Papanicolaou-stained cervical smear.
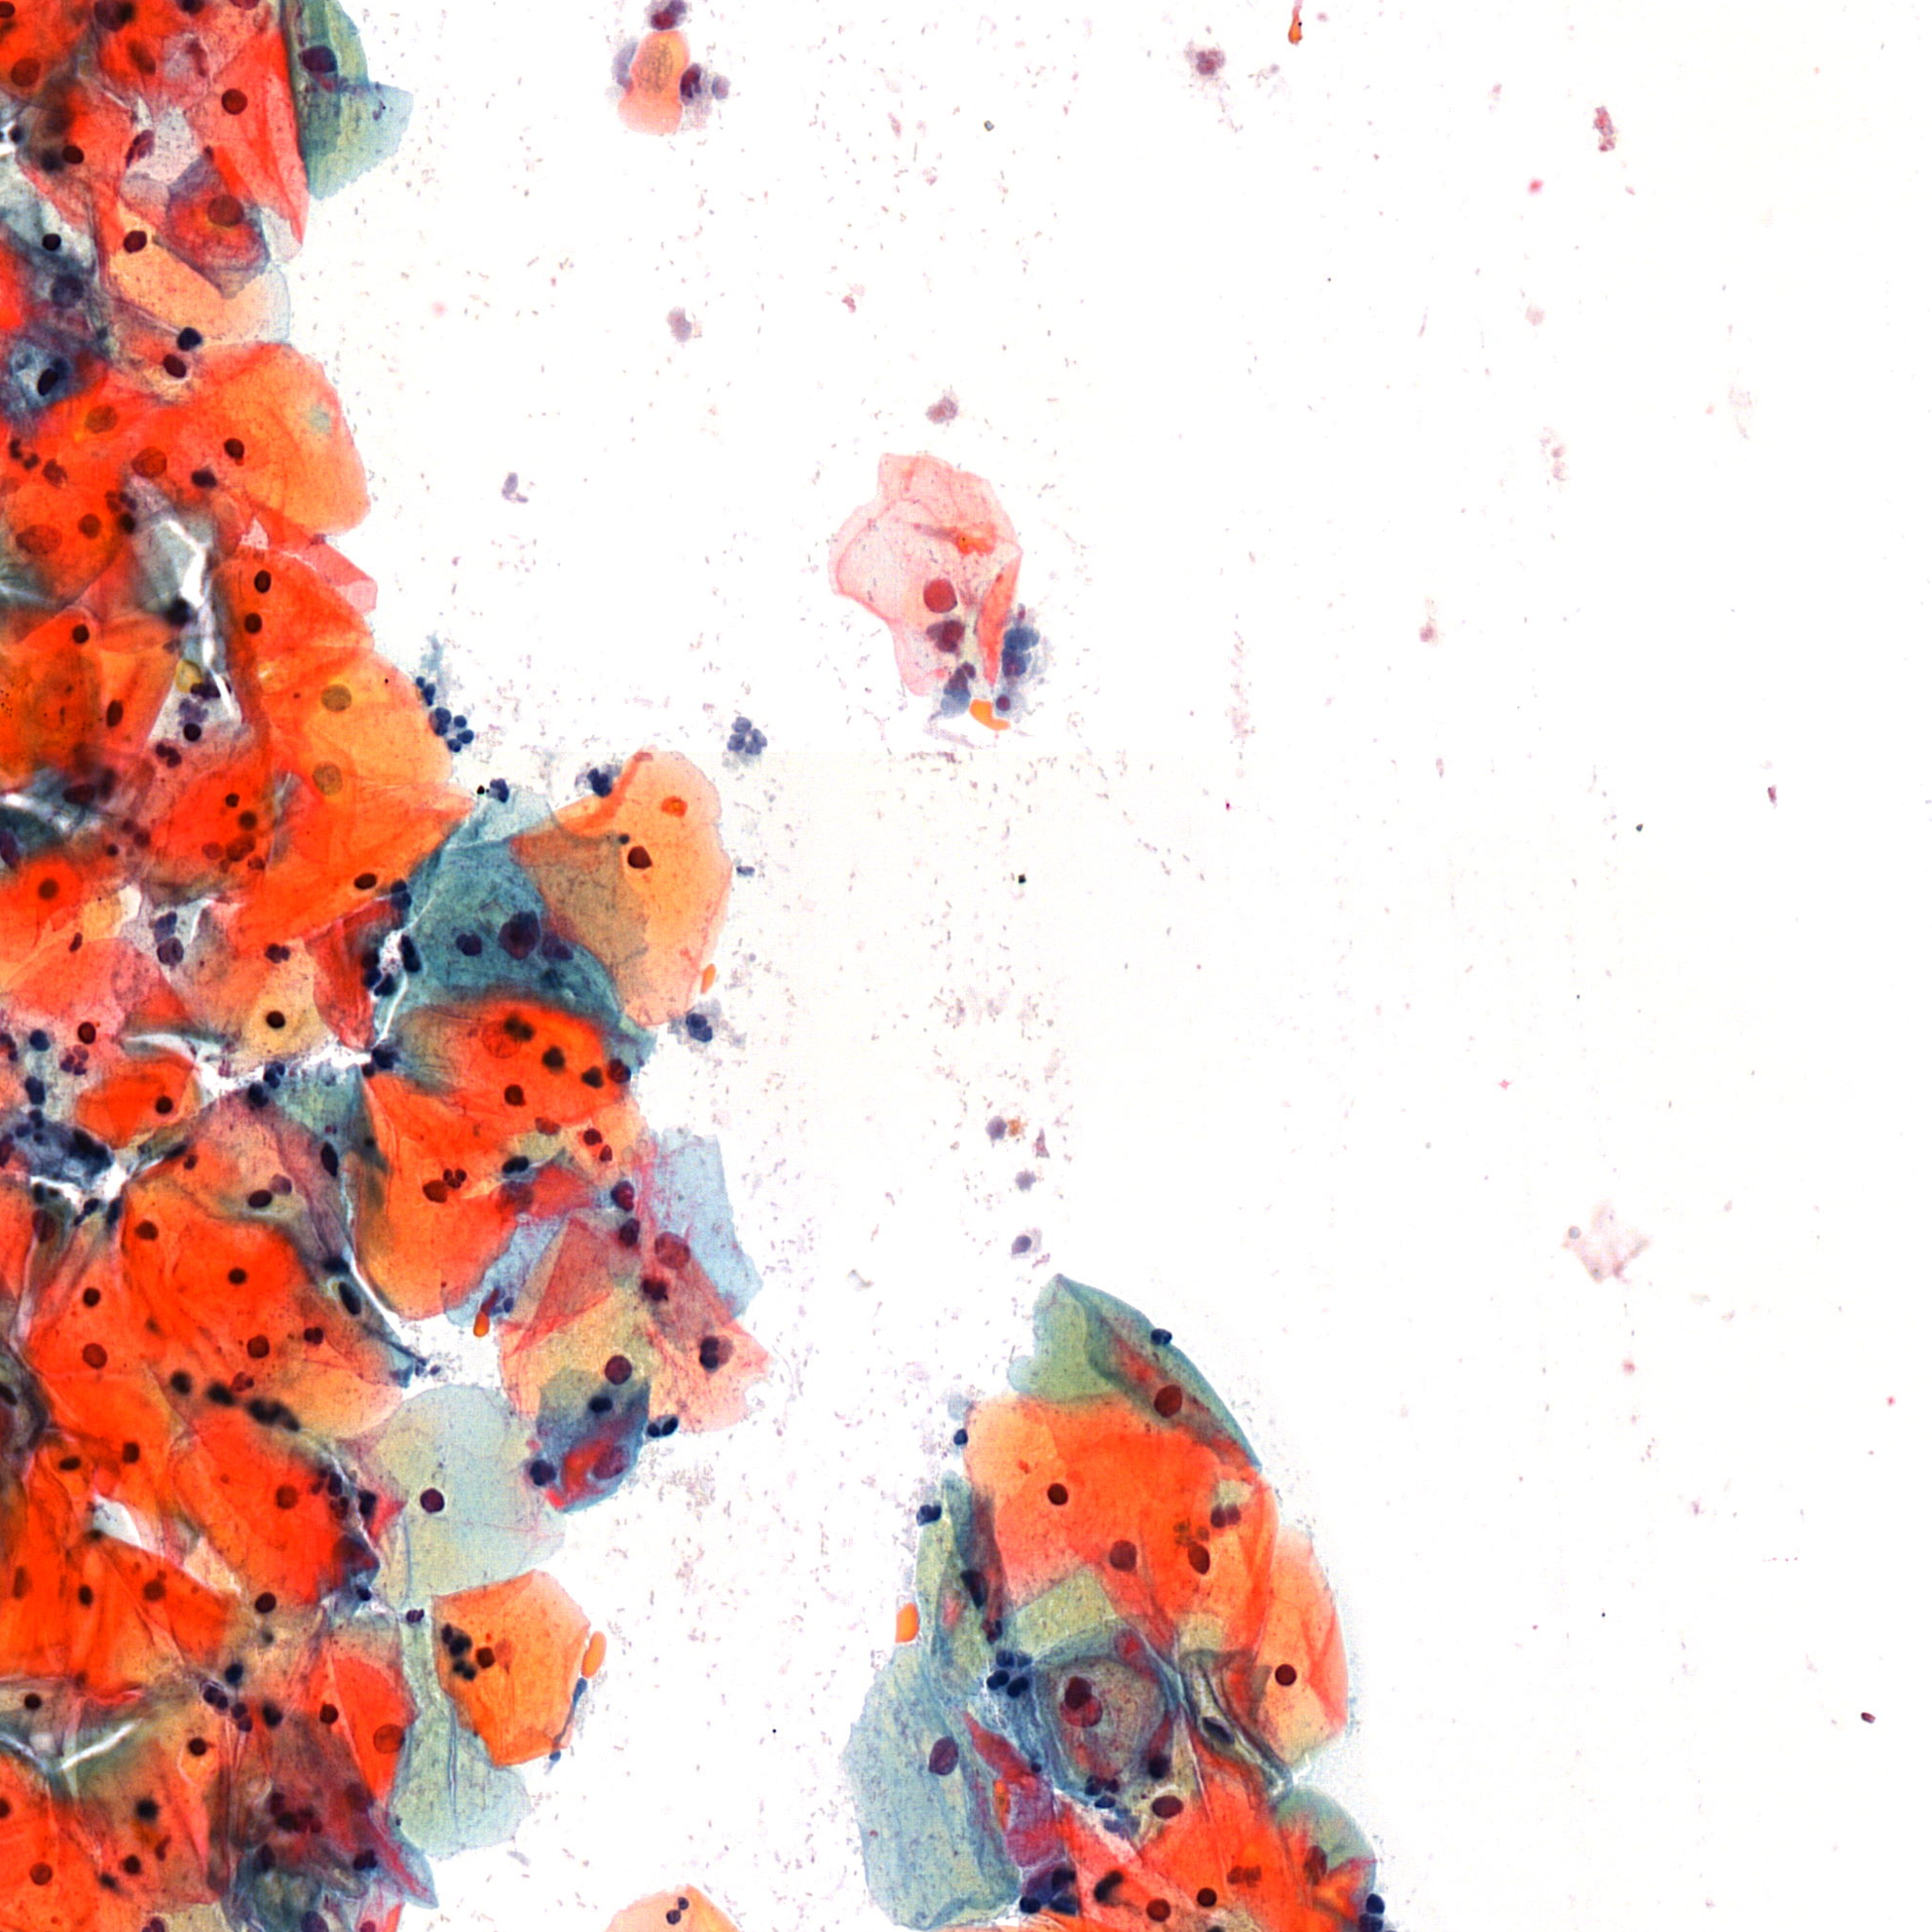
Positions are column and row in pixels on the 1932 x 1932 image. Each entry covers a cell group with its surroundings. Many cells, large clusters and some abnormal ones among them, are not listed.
Negative for intraepithelial lesion or malignancy (NILM): column 17, row 578; column 519, row 915; column 406, row 1068; column 638, row 1241; column 1127, row 1365; column 16, row 1401; column 309, row 1789